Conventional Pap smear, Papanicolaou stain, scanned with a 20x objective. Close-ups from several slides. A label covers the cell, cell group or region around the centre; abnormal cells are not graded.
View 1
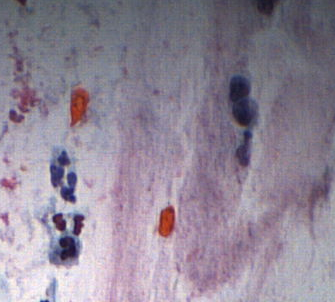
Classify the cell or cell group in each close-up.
Unsuitable for assessment.
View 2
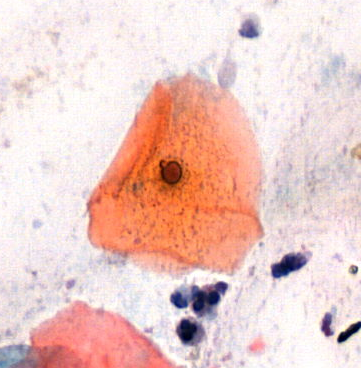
Interpretation: negative for intraepithelial lesion or malignancy (NILM).
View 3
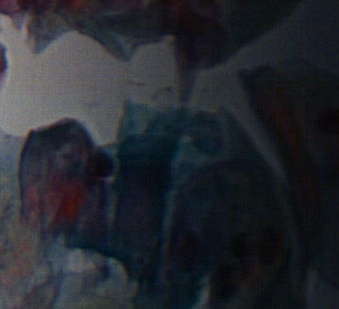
Interpretation: unsuitable for assessment.